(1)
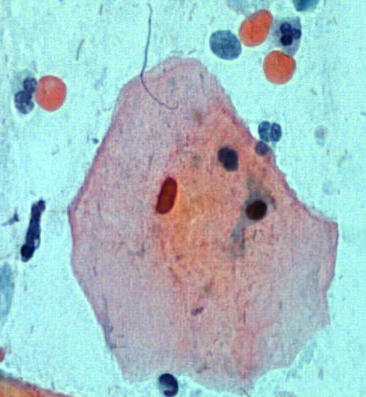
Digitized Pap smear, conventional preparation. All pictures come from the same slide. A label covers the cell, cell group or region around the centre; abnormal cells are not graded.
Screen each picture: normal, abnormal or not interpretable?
Seen here: negative for intraepithelial lesion or malignancy (NILM).
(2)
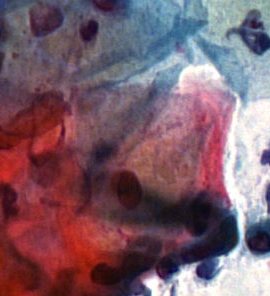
Interpretation: unsuitable for assessment.
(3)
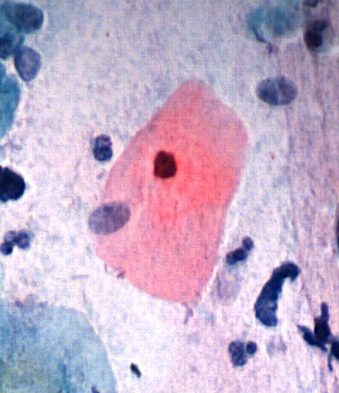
Read as negative for intraepithelial lesion or malignancy (NILM).
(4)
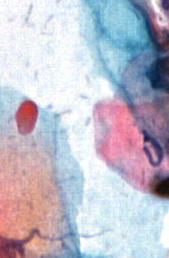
Read as unsuitable for assessment.
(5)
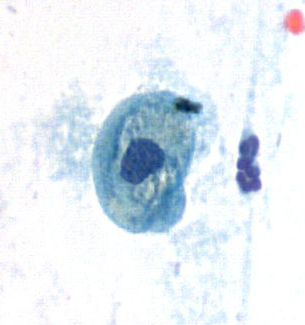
Read as abnormal epithelial cells.
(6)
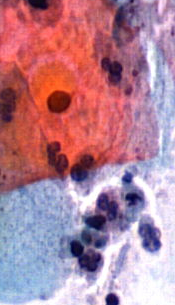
Negative for intraepithelial lesion or malignancy (NILM).